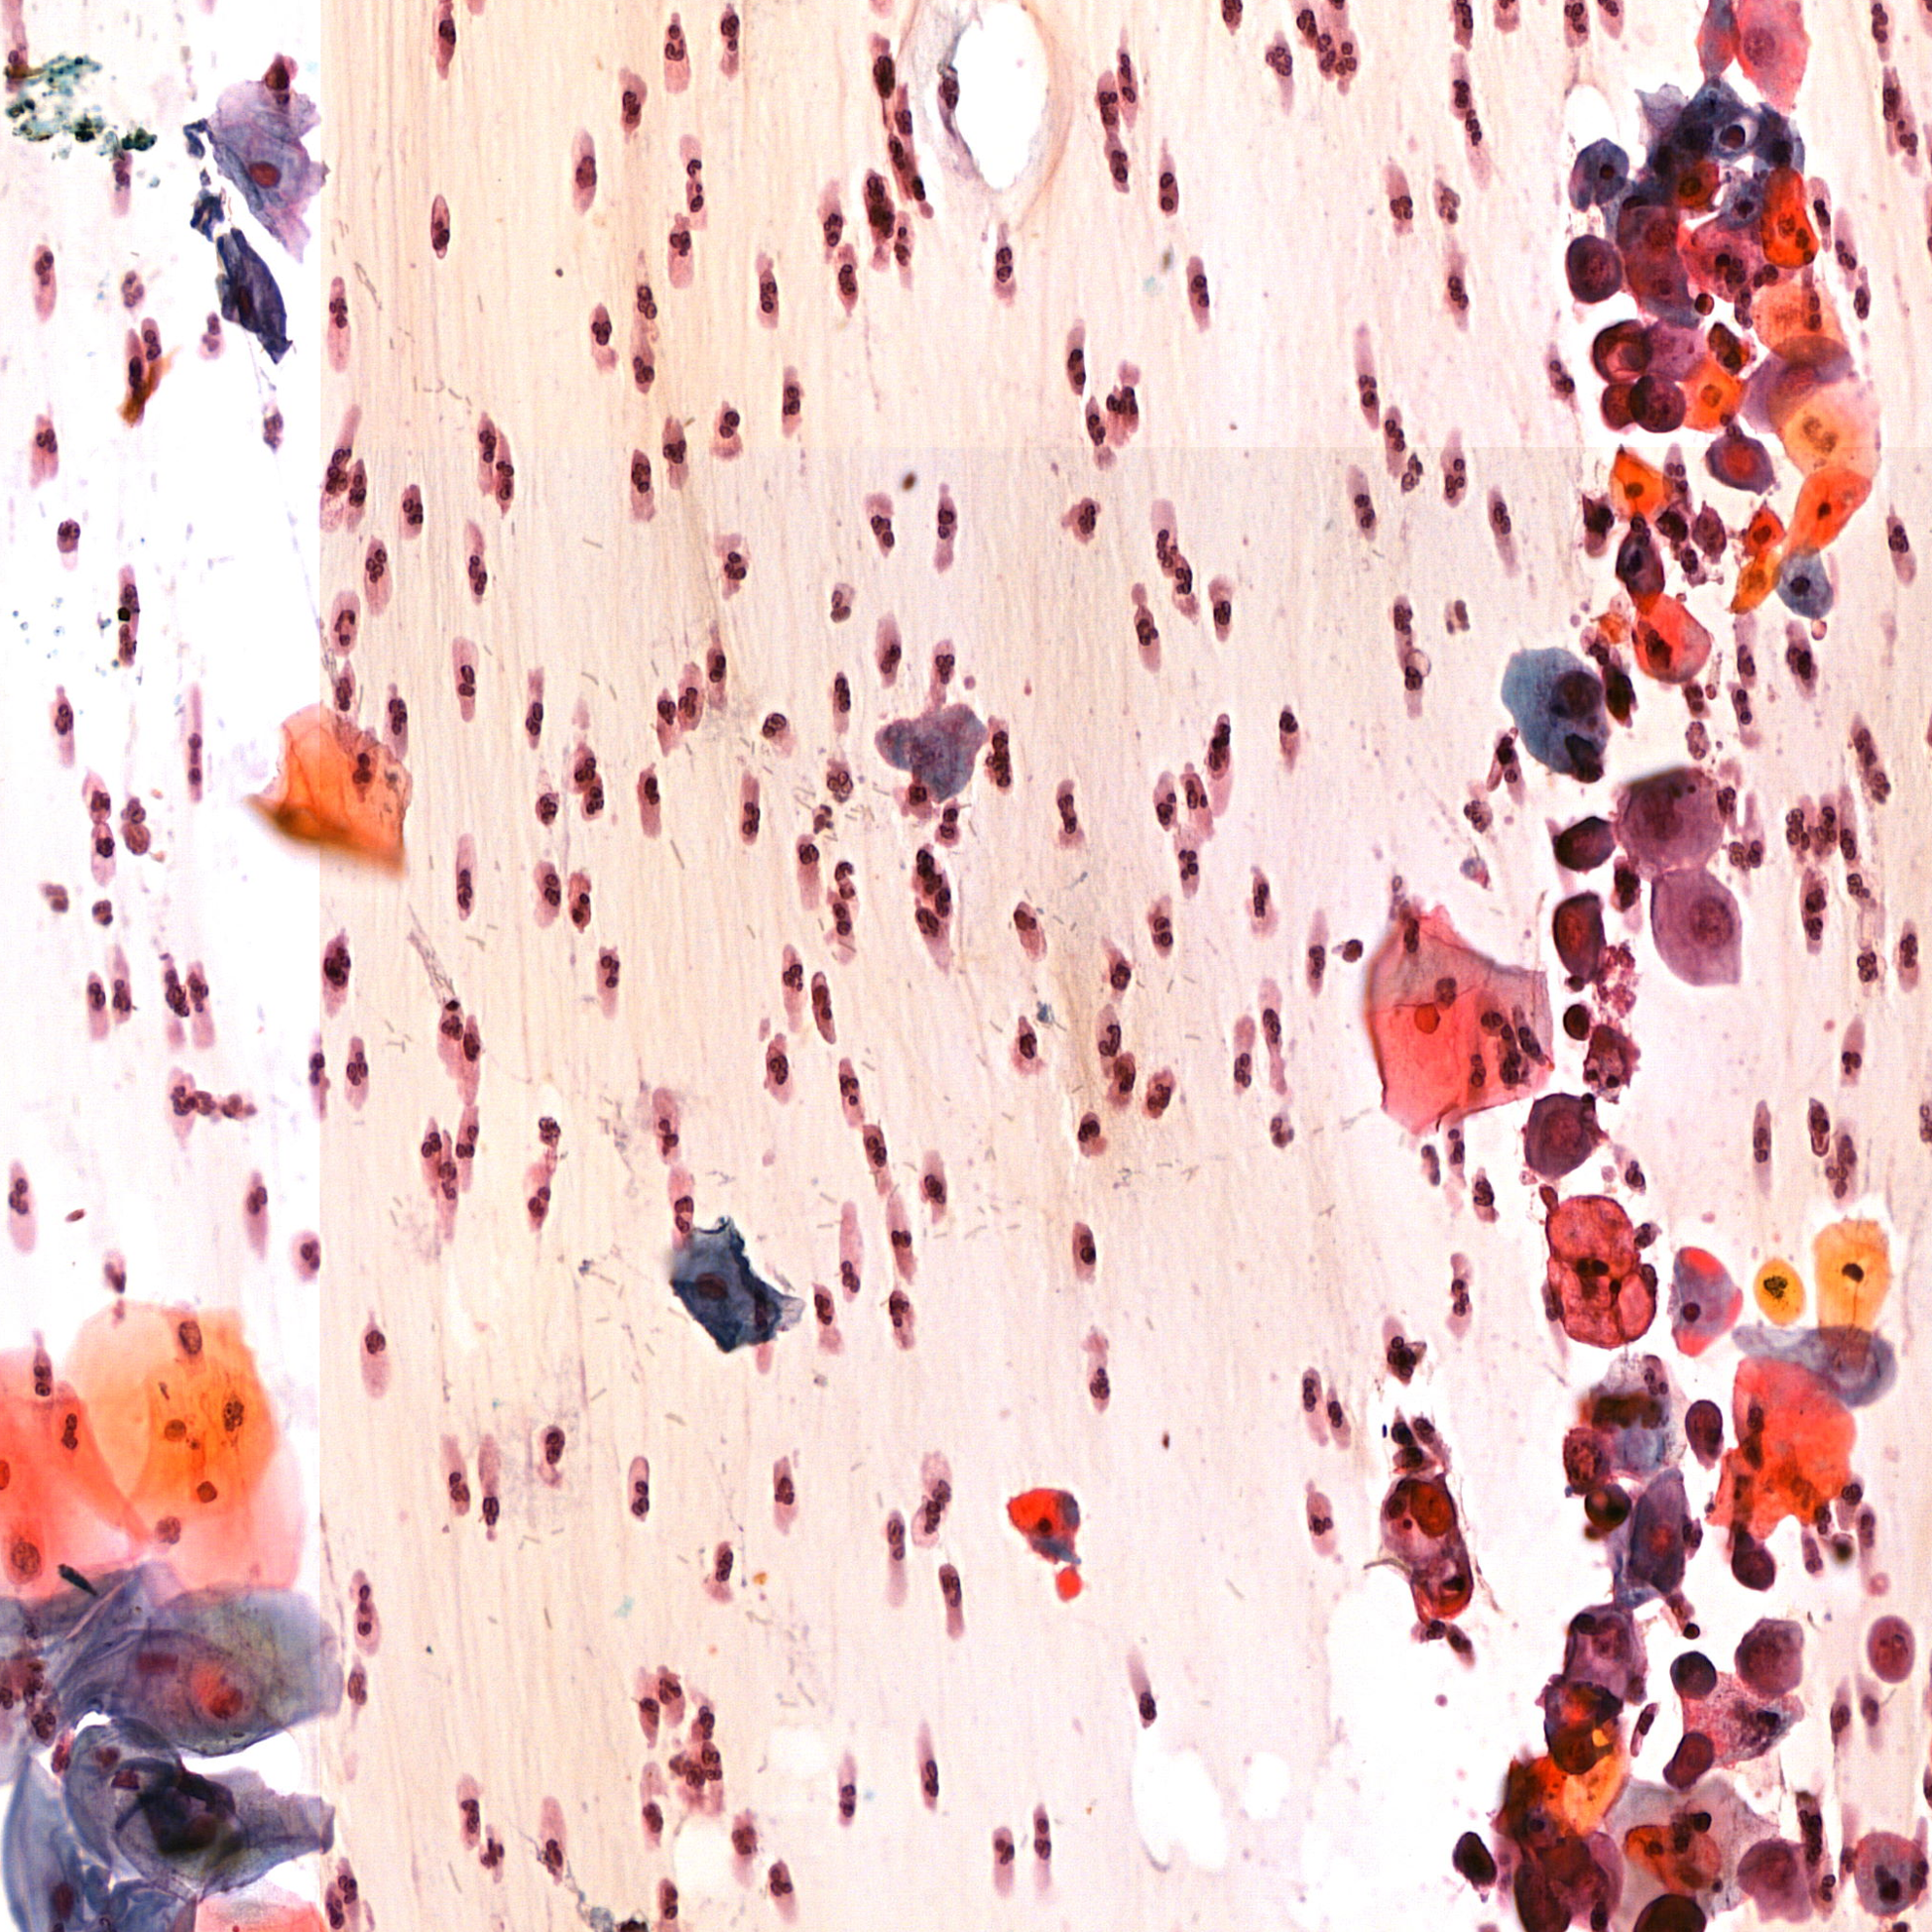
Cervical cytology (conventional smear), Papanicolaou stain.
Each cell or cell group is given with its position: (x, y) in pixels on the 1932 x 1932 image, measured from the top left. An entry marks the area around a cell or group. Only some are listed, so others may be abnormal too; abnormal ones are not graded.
1. Normal cells (NILM): (265, 161)
2. Epithelial cell abnormality: (1565, 717)
3. Normal cells (NILM): (1855, 1356)
4. Normal cells (NILM): (234, 1662)
5. Not interpretable: (204, 1886)